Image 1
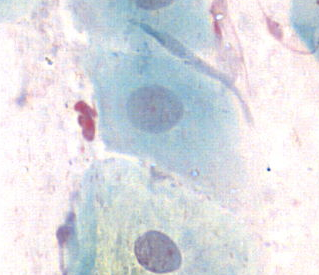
Cervical cytology (conventional smear), Papanicolaou stain.
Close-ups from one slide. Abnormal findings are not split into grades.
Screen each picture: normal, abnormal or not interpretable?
Seen here: abnormal epithelial cells.
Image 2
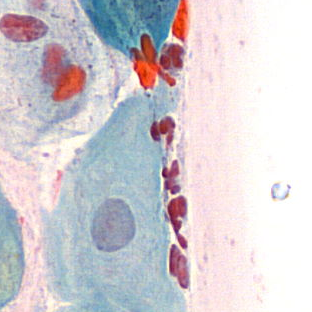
Abnormal epithelial cells.
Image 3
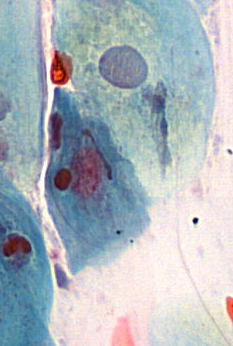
Abnormal epithelial cells.
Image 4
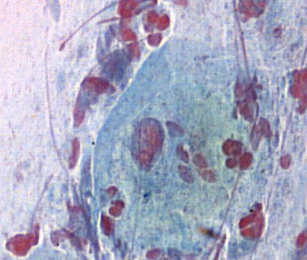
Seen here: negative for intraepithelial lesion or malignancy (NILM).
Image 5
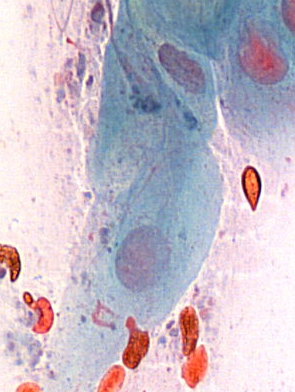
Abnormal epithelial cells.